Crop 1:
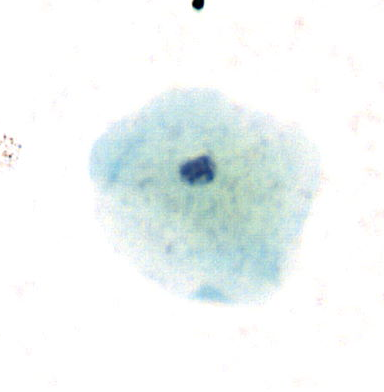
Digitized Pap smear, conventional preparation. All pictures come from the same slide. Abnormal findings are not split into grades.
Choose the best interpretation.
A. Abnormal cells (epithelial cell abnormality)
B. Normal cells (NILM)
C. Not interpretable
B. Normal cells (NILM)
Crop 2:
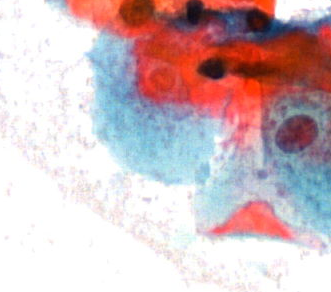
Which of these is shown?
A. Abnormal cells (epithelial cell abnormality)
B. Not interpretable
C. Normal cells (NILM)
B. Not interpretable